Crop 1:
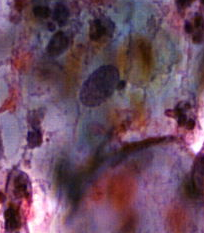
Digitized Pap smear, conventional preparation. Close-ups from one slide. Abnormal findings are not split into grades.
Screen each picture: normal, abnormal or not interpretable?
Seen here: not interpretable.
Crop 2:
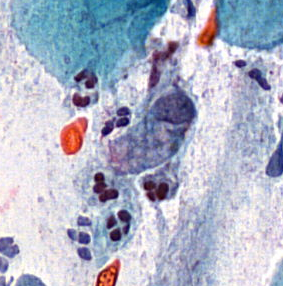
Classified as not interpretable.
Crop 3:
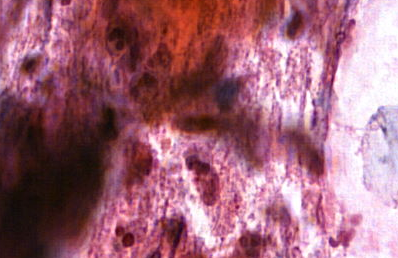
Interpretation: not interpretable.
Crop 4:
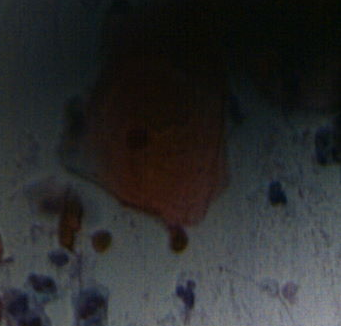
Classified as not interpretable.